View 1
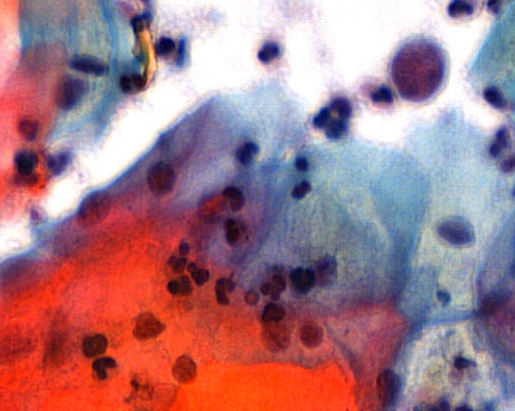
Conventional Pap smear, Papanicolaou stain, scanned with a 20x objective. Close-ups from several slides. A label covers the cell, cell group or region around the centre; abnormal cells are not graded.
Seen here: unsuitable for assessment.
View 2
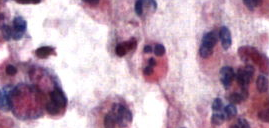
Interpretation: unsuitable for assessment.
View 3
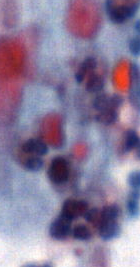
Unsuitable for assessment.
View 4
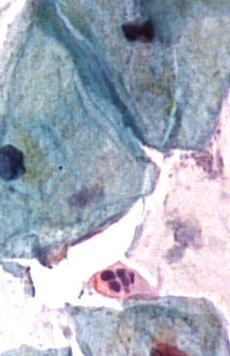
Seen here: unsuitable for assessment.